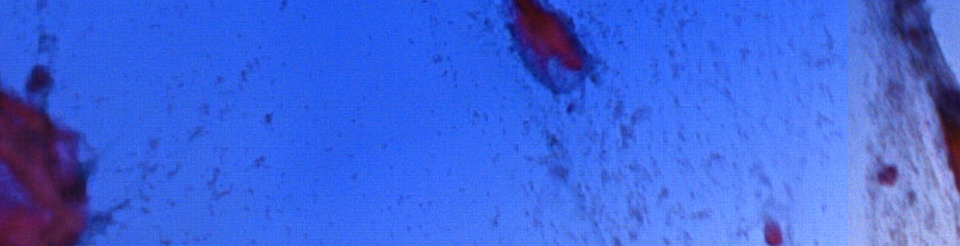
Cervical cytology (conventional smear), Papanicolaou stain.
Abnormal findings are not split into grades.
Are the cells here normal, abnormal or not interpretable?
Seen here: unsuitable for assessment.